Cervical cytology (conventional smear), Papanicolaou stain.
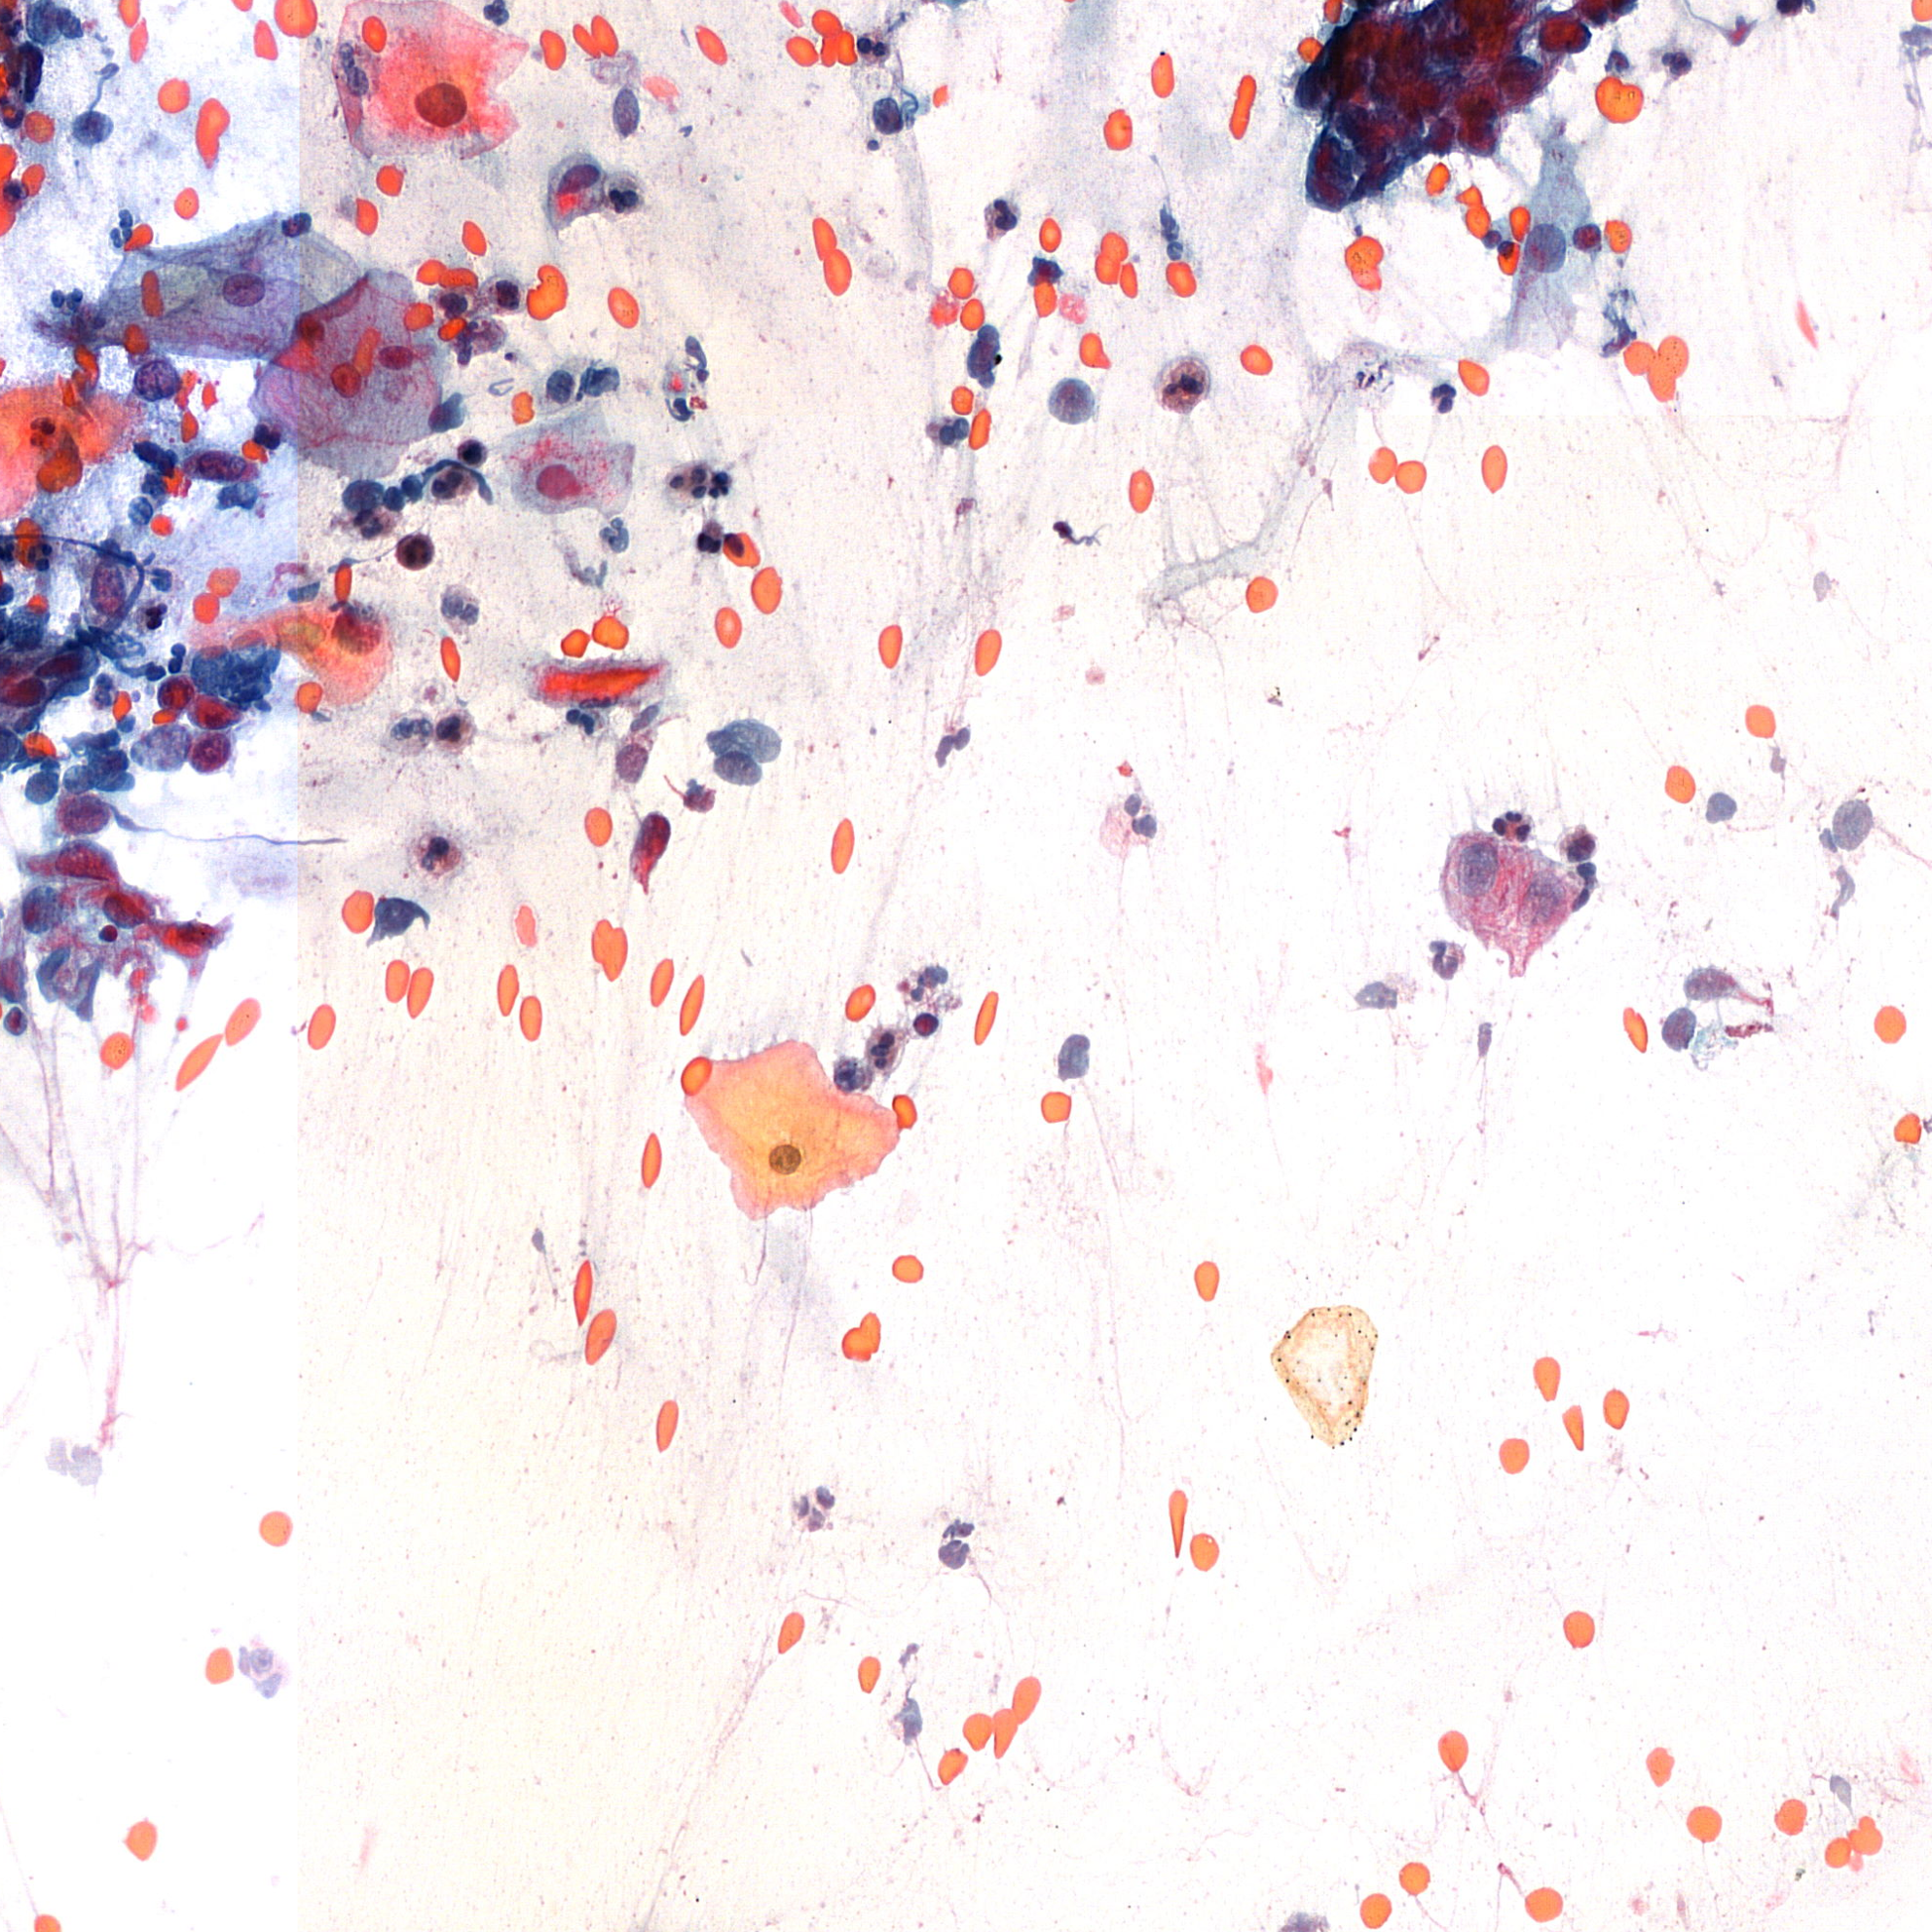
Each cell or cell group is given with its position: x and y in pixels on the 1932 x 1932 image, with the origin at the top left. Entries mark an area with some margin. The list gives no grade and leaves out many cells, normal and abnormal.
1. Epithelial cell abnormality: x=1552, y=276
2. Normal cells (NILM): x=276, y=287
3. Normal cells (NILM): x=320, y=403
4. Epithelial cell abnormality: x=59, y=442
5. Epithelial cell abnormality: x=571, y=448
6. Epithelial cell abnormality: x=23, y=715
7. Epithelial cell abnormality: x=1511, y=890
8. Normal cells (NILM): x=789, y=1126